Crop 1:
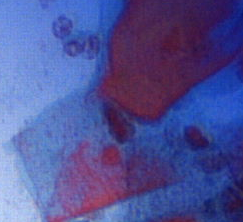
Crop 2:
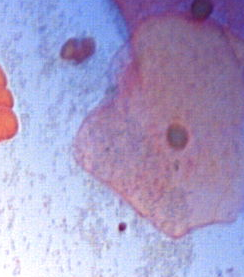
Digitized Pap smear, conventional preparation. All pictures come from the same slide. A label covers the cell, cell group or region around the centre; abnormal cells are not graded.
{"crop_1": "not interpretable", "crop_2": "not interpretable"}